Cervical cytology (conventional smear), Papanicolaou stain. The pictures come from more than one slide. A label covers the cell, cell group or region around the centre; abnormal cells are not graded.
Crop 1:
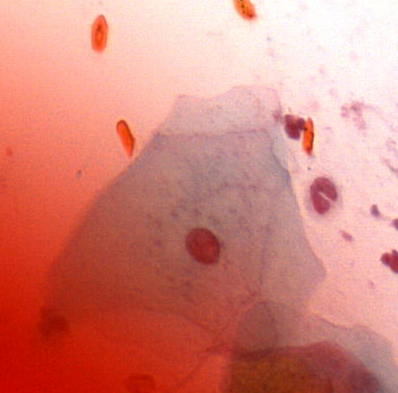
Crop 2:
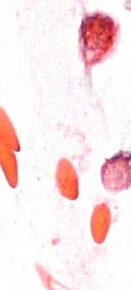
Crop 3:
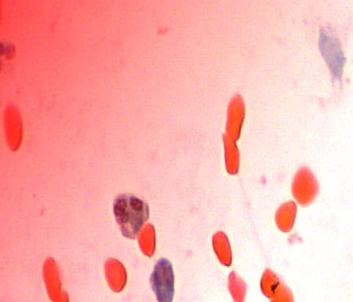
Crop 1: no epithelial abnormality (NILM)
Crop 2: not interpretable
Crop 3: not interpretable